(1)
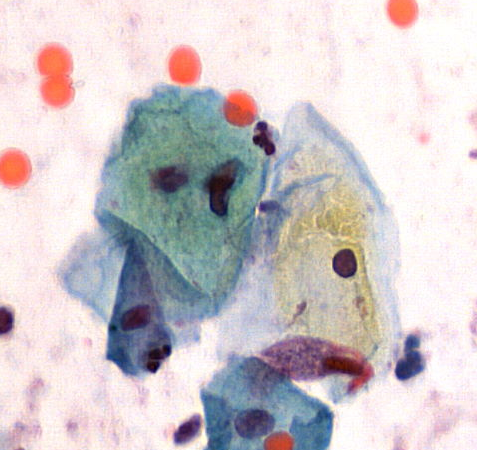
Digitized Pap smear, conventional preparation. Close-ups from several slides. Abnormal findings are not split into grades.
{"screening_result": "normal cells (NILM)"}
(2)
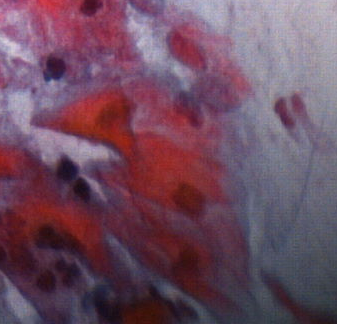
{"screening_result": "not interpretable"}